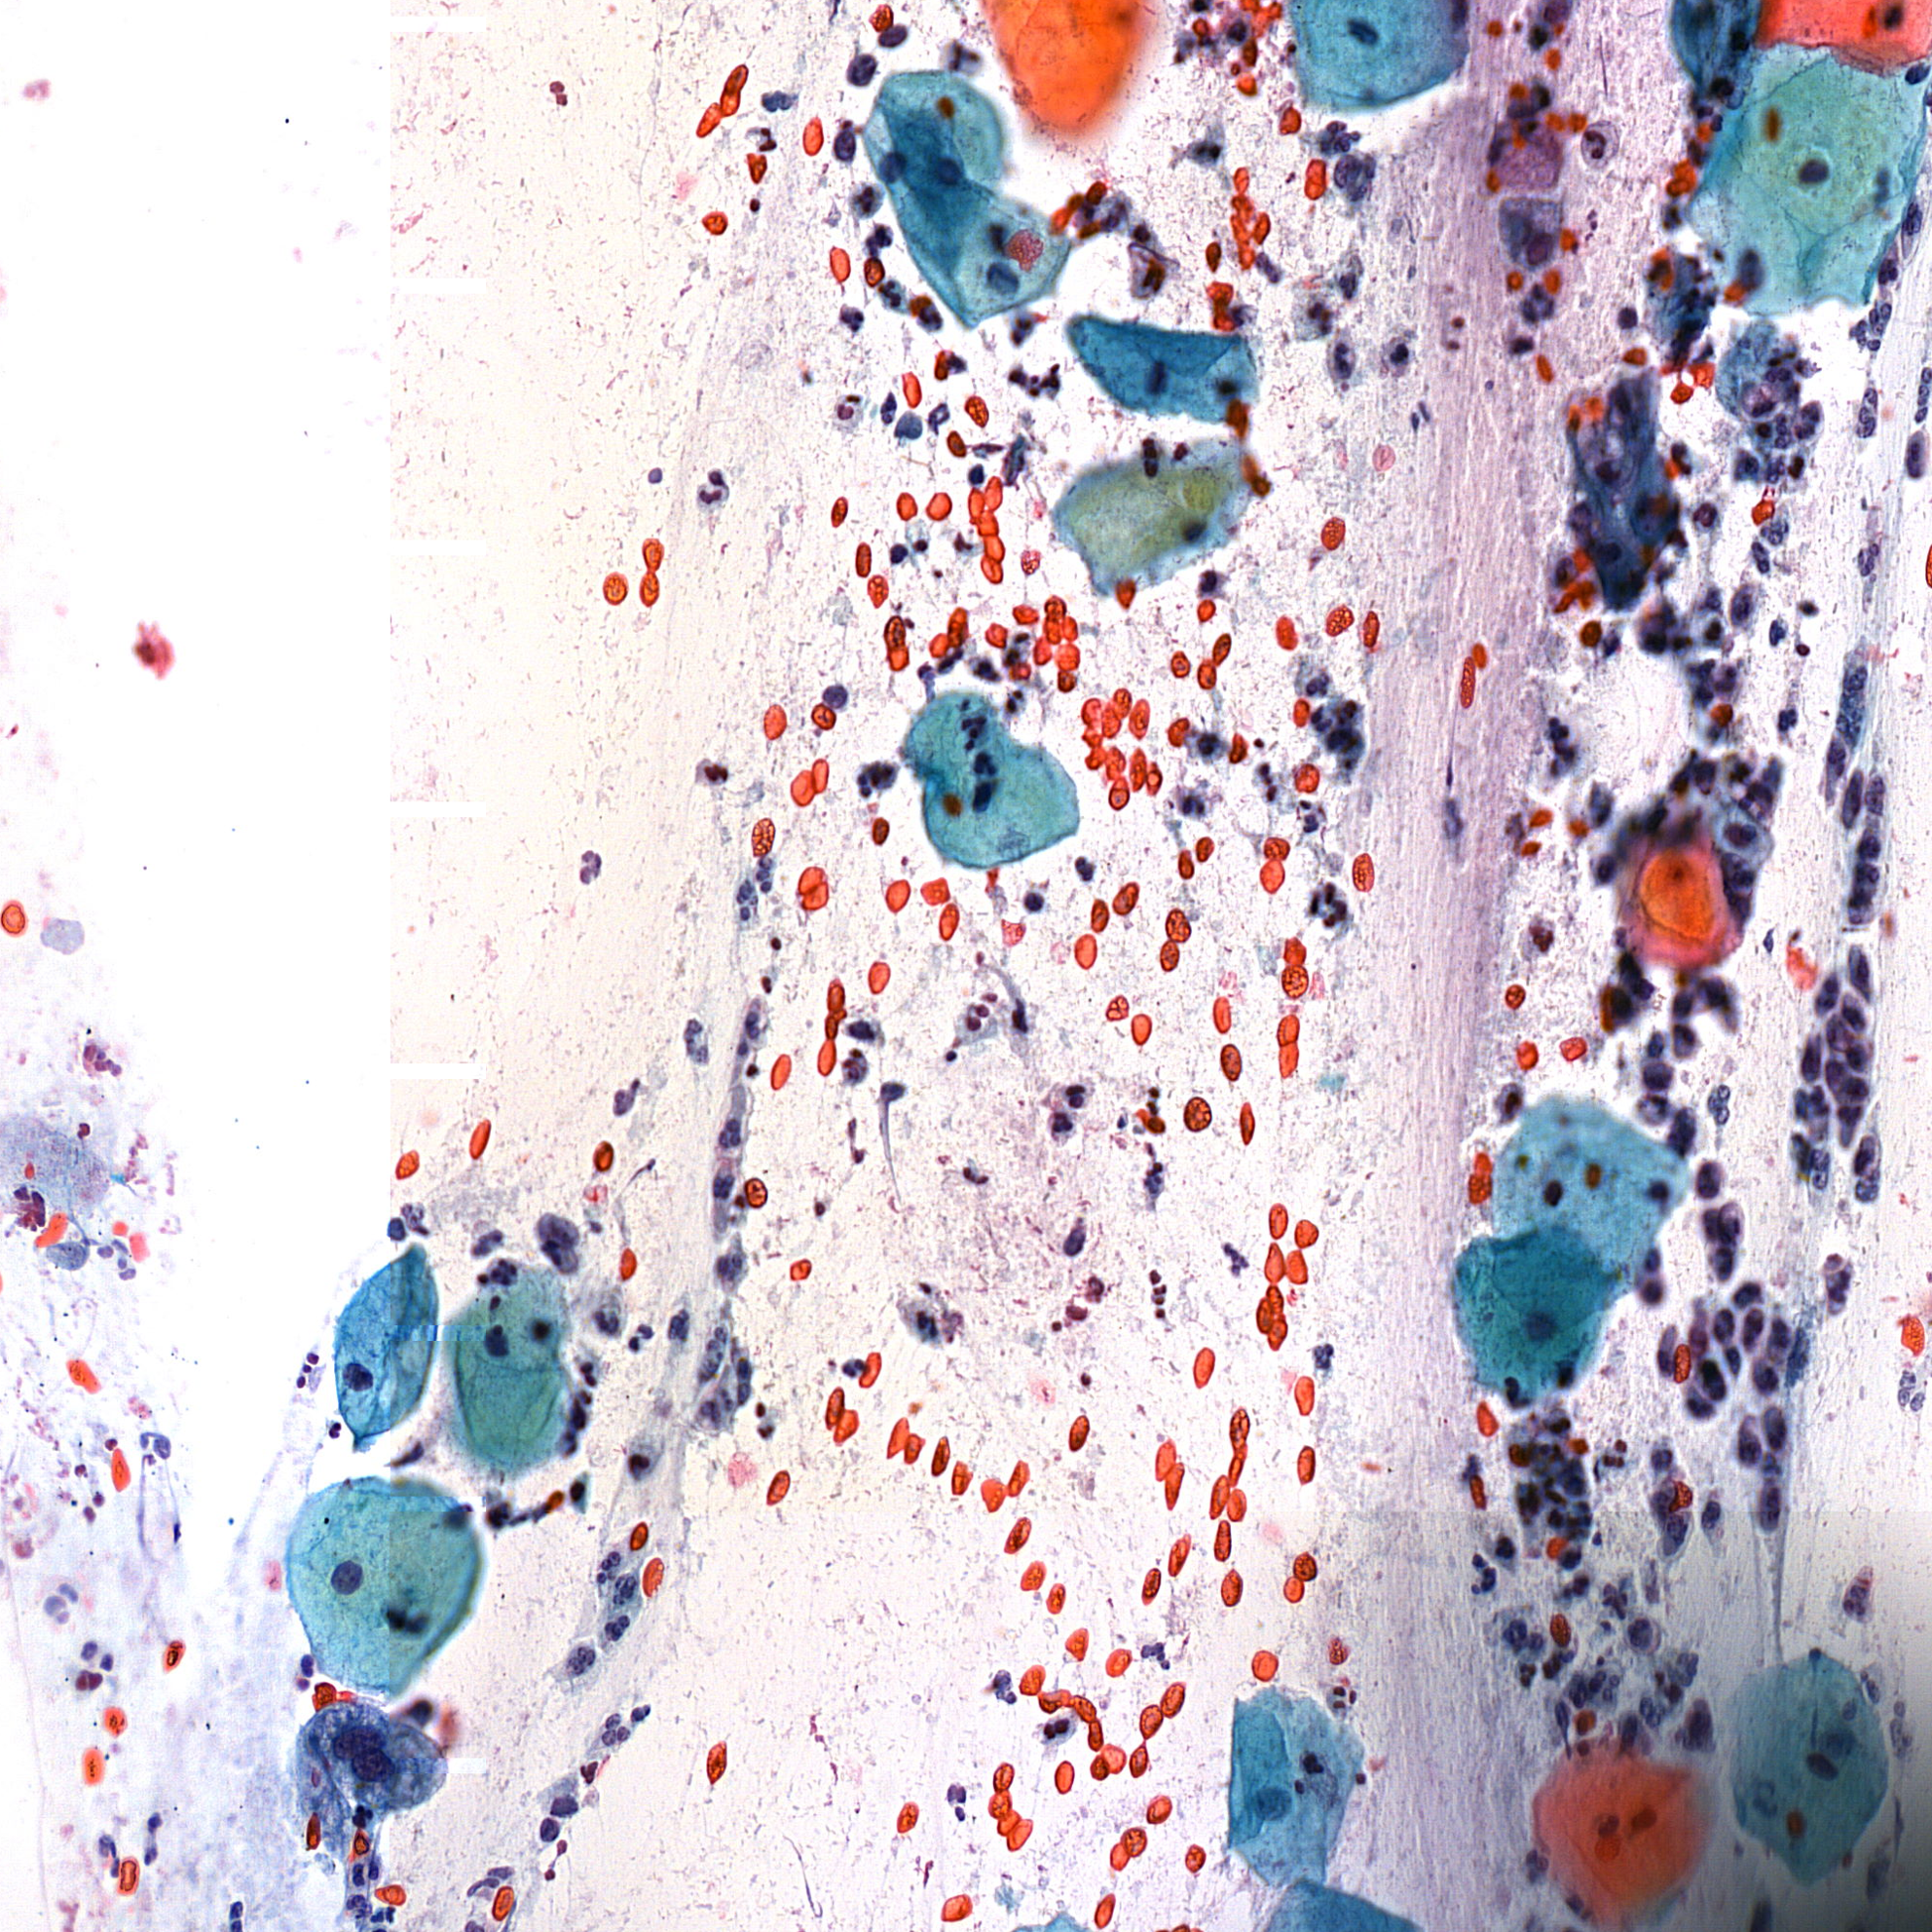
Cervical cytology (conventional smear), Papanicolaou stain.
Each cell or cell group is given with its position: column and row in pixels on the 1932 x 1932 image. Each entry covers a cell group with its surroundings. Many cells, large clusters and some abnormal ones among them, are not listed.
1. Not interpretable: column 1081, row 67
2. Normal, NILM: column 972, row 205
3. Not interpretable: column 1764, row 391
4. Normal, NILM: column 990, row 780
5. Not interpretable: column 1133, row 784
6. Normal, NILM: column 1681, row 906
7. Normal, NILM: column 1559, row 1245
8. Normal, NILM: column 384, row 1355
9. Normal, NILM: column 513, row 1368
10. Normal, NILM: column 1802, row 1753